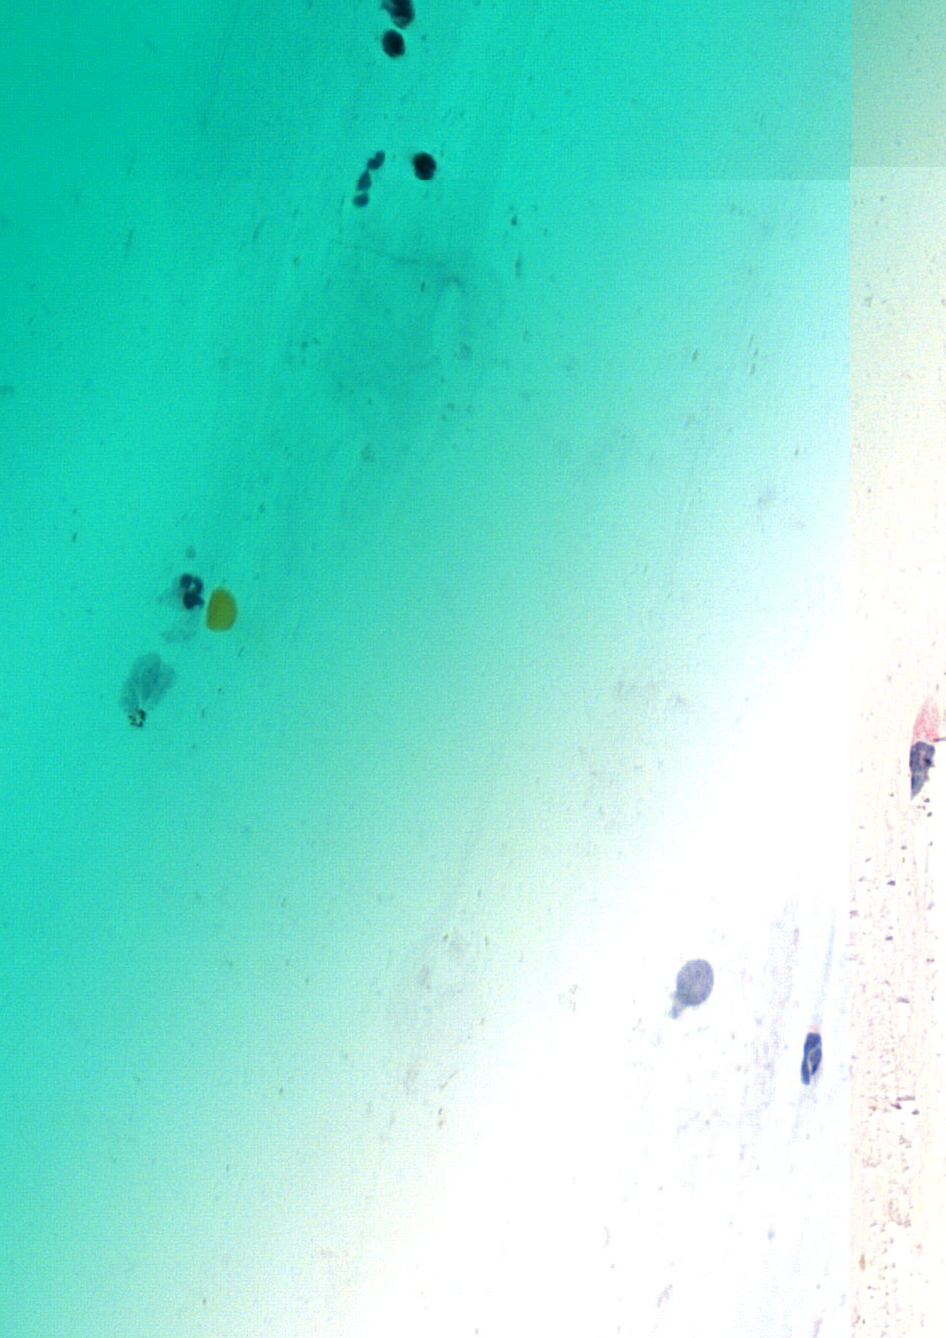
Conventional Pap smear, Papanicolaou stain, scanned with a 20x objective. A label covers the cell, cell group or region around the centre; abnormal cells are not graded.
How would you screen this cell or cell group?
Classified as unsuitable for assessment.